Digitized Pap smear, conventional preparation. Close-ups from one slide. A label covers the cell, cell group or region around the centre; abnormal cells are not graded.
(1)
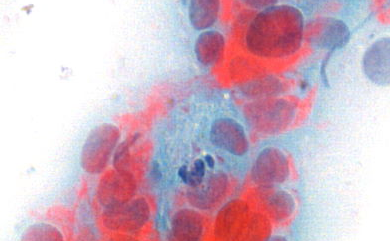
{"screening_result": "abnormal cells (epithelial cell abnormality)"}
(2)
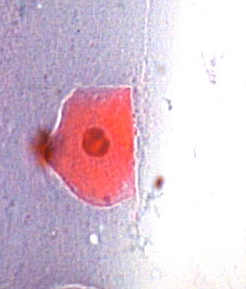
{"screening_result": "normal cells (NILM)"}
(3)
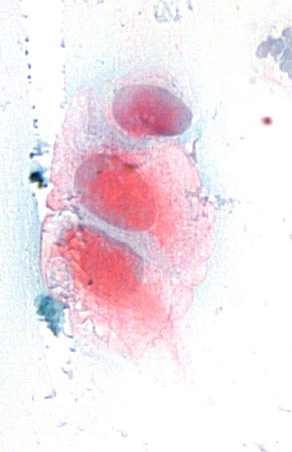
{"screening_result": "abnormal cells (epithelial cell abnormality)"}
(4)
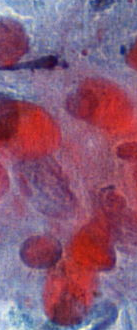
{"screening_result": "abnormal cells (epithelial cell abnormality)"}